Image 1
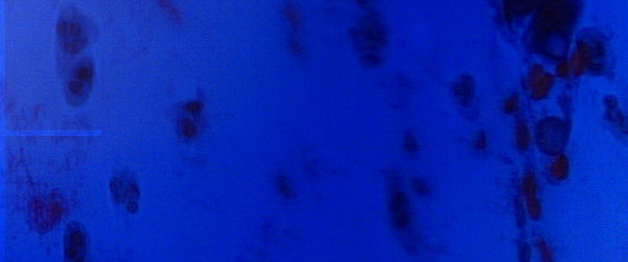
Papanicolaou-stained cervical smear.
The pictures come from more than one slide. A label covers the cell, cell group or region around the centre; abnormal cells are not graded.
Screening result: unsuitable for assessment
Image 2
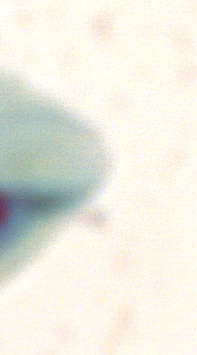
Screening result: unsuitable for assessment
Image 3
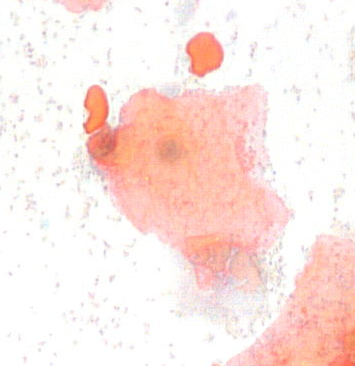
Screening result: unsuitable for assessment
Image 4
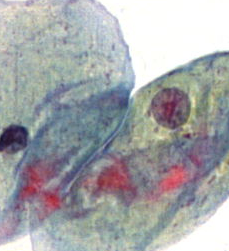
Screening result: negative for intraepithelial lesion or malignancy (NILM)